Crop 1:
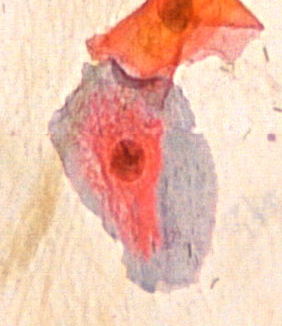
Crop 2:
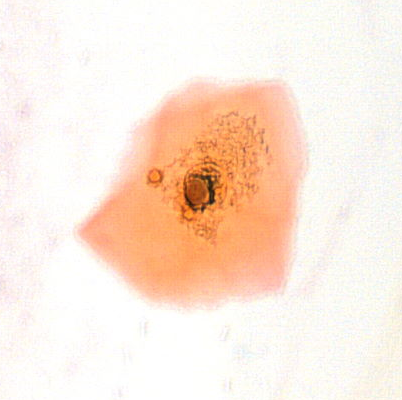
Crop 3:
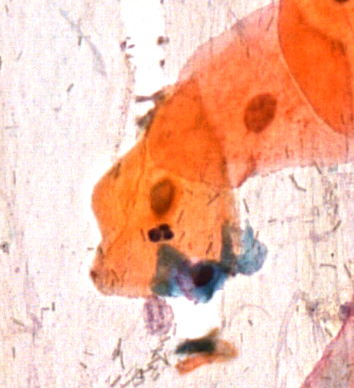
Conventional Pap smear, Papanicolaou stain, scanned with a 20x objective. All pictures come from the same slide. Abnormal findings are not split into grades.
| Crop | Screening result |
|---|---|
| 1 | negative for intraepithelial lesion or malignancy (NILM) |
| 2 | negative for intraepithelial lesion or malignancy (NILM) |
| 3 | negative for intraepithelial lesion or malignancy (NILM) |